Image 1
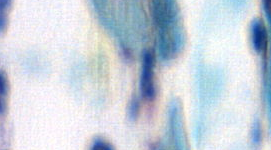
Digitized Pap smear, conventional preparation.
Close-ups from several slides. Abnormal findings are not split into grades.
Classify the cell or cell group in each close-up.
Classified as unsuitable for assessment.
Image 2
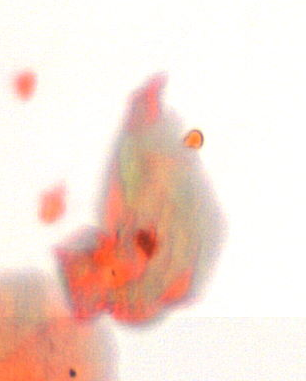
Seen here: normal cells (NILM).
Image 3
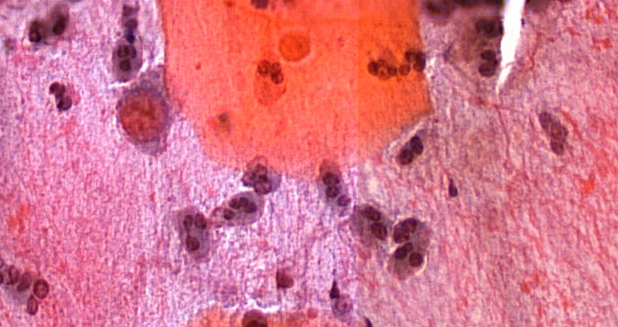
Classified as unsuitable for assessment.